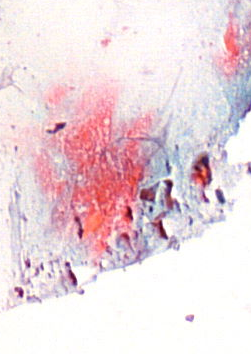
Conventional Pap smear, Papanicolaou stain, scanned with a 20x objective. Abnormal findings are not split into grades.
Interpretation: not suitable for evaluation.